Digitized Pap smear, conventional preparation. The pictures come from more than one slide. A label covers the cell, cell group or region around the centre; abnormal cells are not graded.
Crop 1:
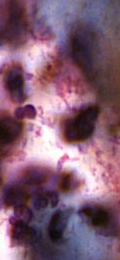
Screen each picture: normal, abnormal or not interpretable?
Read as not interpretable.
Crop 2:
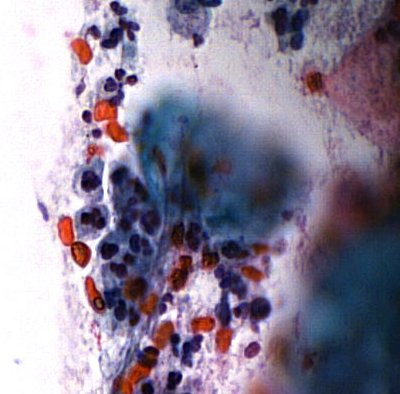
Seen here: not interpretable.
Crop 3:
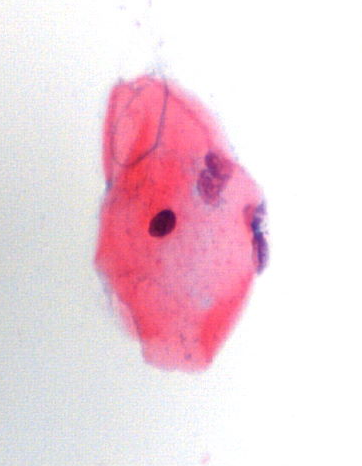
Read as negative for intraepithelial lesion or malignancy (NILM).
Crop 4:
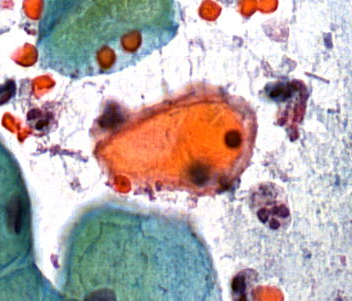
Negative for intraepithelial lesion or malignancy (NILM).